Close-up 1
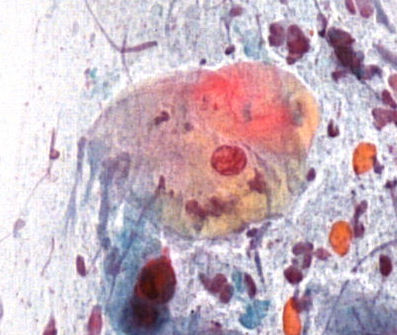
Cervical cytology (conventional smear), Papanicolaou stain.
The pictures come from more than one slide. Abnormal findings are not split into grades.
Negative for intraepithelial lesion or malignancy (NILM).
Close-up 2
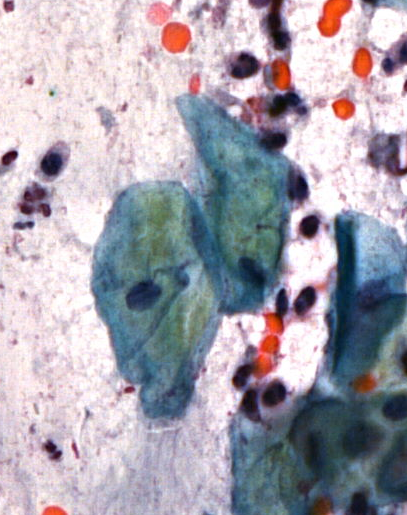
Negative for intraepithelial lesion or malignancy (NILM).